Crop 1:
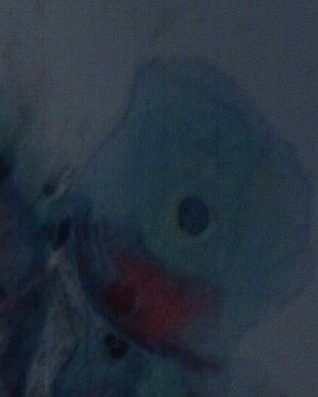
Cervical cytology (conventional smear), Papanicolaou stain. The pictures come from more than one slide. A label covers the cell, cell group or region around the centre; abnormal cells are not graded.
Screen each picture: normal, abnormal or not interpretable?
No epithelial abnormality (NILM).
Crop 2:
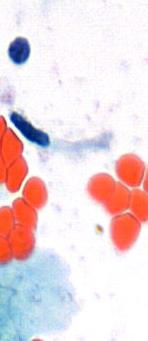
Interpretation: unsuitable for assessment.
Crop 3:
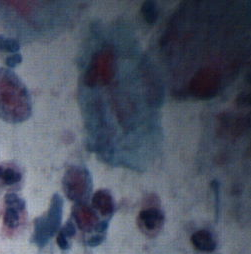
Read as unsuitable for assessment.
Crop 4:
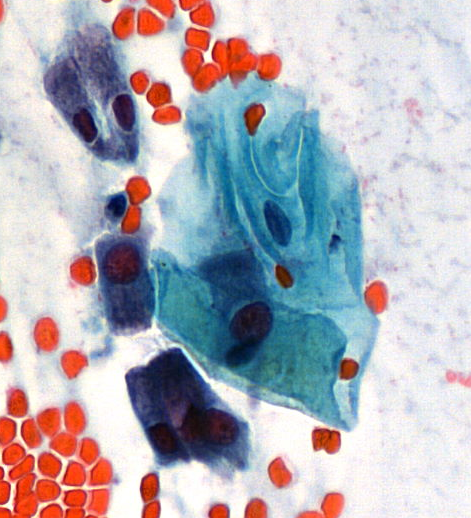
Abnormal epithelial cells.